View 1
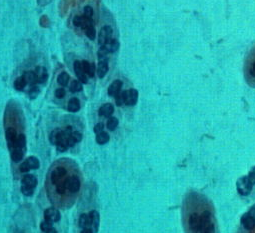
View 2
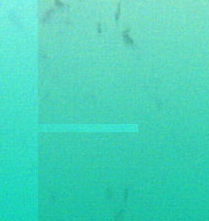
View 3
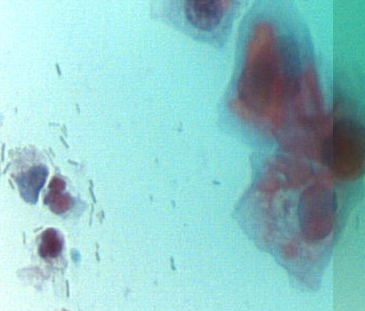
Papanicolaou-stained cervical smear.
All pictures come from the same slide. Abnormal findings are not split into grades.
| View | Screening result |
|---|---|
| 1 | not interpretable |
| 2 | not interpretable |
| 3 | epithelial cell abnormality |